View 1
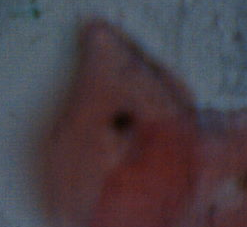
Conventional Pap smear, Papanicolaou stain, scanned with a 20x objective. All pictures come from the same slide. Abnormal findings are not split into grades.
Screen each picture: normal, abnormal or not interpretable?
Unsuitable for assessment.
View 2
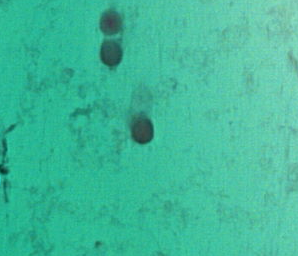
Seen here: unsuitable for assessment.
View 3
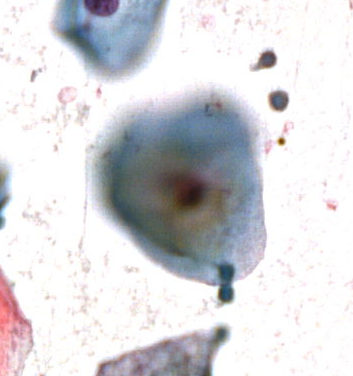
Classified as unsuitable for assessment.